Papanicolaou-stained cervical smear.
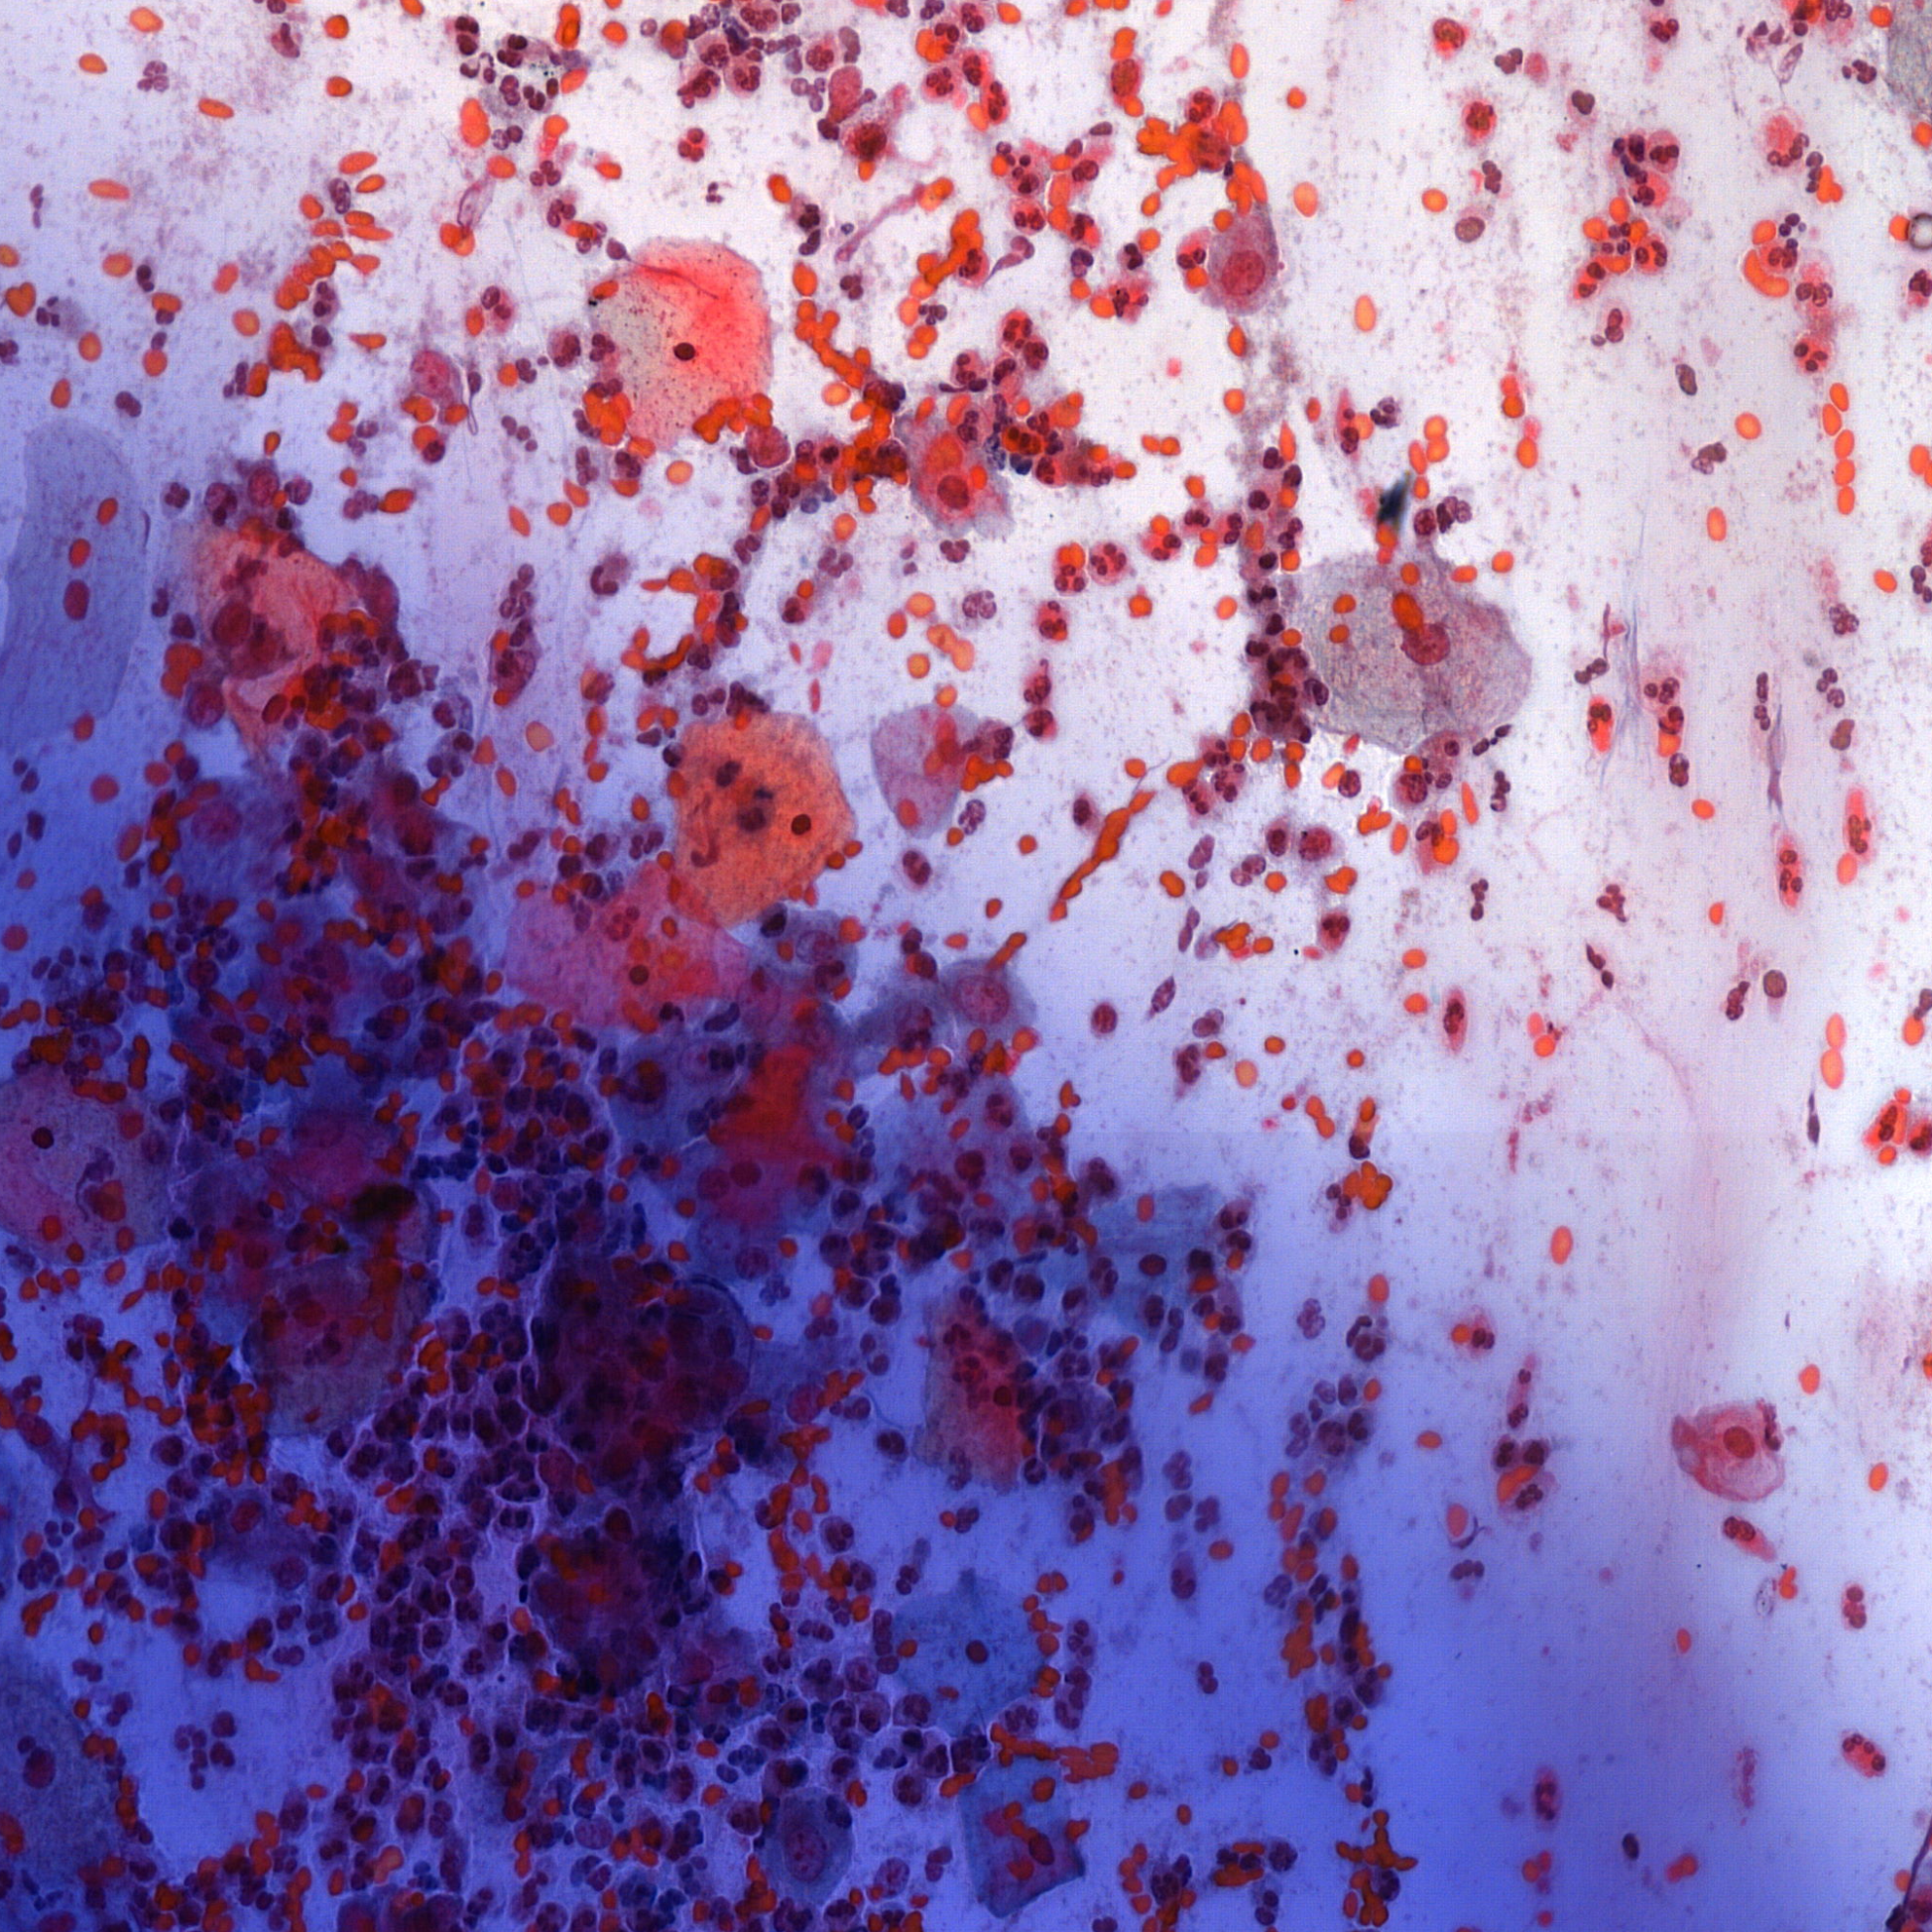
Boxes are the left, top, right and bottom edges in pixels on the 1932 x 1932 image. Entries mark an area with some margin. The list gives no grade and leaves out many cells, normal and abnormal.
Not suitable for evaluation: left=777, top=302, right=1161, bottom=596; left=1751, top=1407, right=1932, bottom=1674